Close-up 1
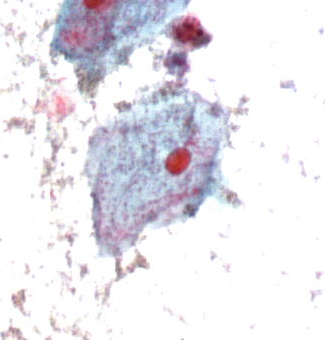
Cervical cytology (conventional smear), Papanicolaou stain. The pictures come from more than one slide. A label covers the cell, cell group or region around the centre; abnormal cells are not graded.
Read as no epithelial abnormality (NILM).
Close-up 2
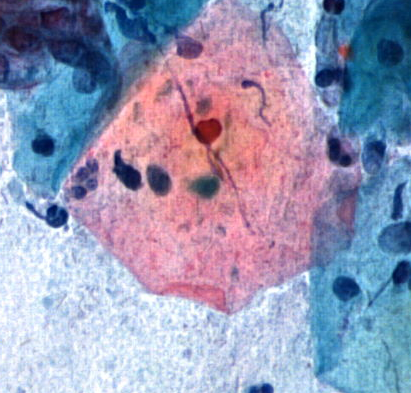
Classified as no epithelial abnormality (NILM).